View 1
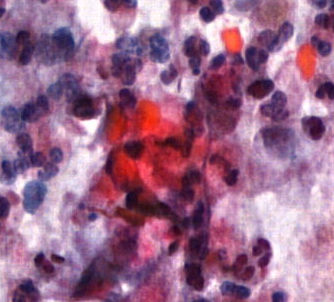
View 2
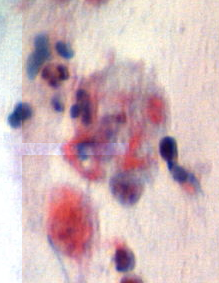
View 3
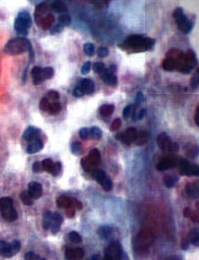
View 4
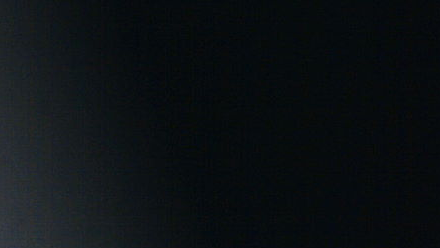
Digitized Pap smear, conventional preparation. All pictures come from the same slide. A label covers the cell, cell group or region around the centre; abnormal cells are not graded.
View 1: not suitable for evaluation
View 2: not suitable for evaluation
View 3: not suitable for evaluation
View 4: not suitable for evaluation